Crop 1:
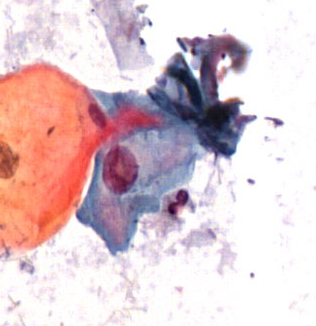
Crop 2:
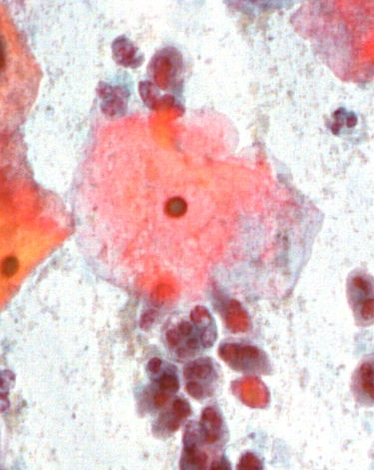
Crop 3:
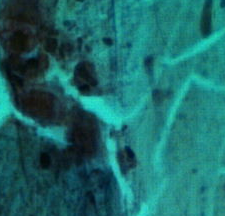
Papanicolaou-stained cervical smear.
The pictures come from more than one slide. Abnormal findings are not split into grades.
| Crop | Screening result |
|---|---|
| 1 | normal, NILM |
| 2 | normal, NILM |
| 3 | not interpretable |